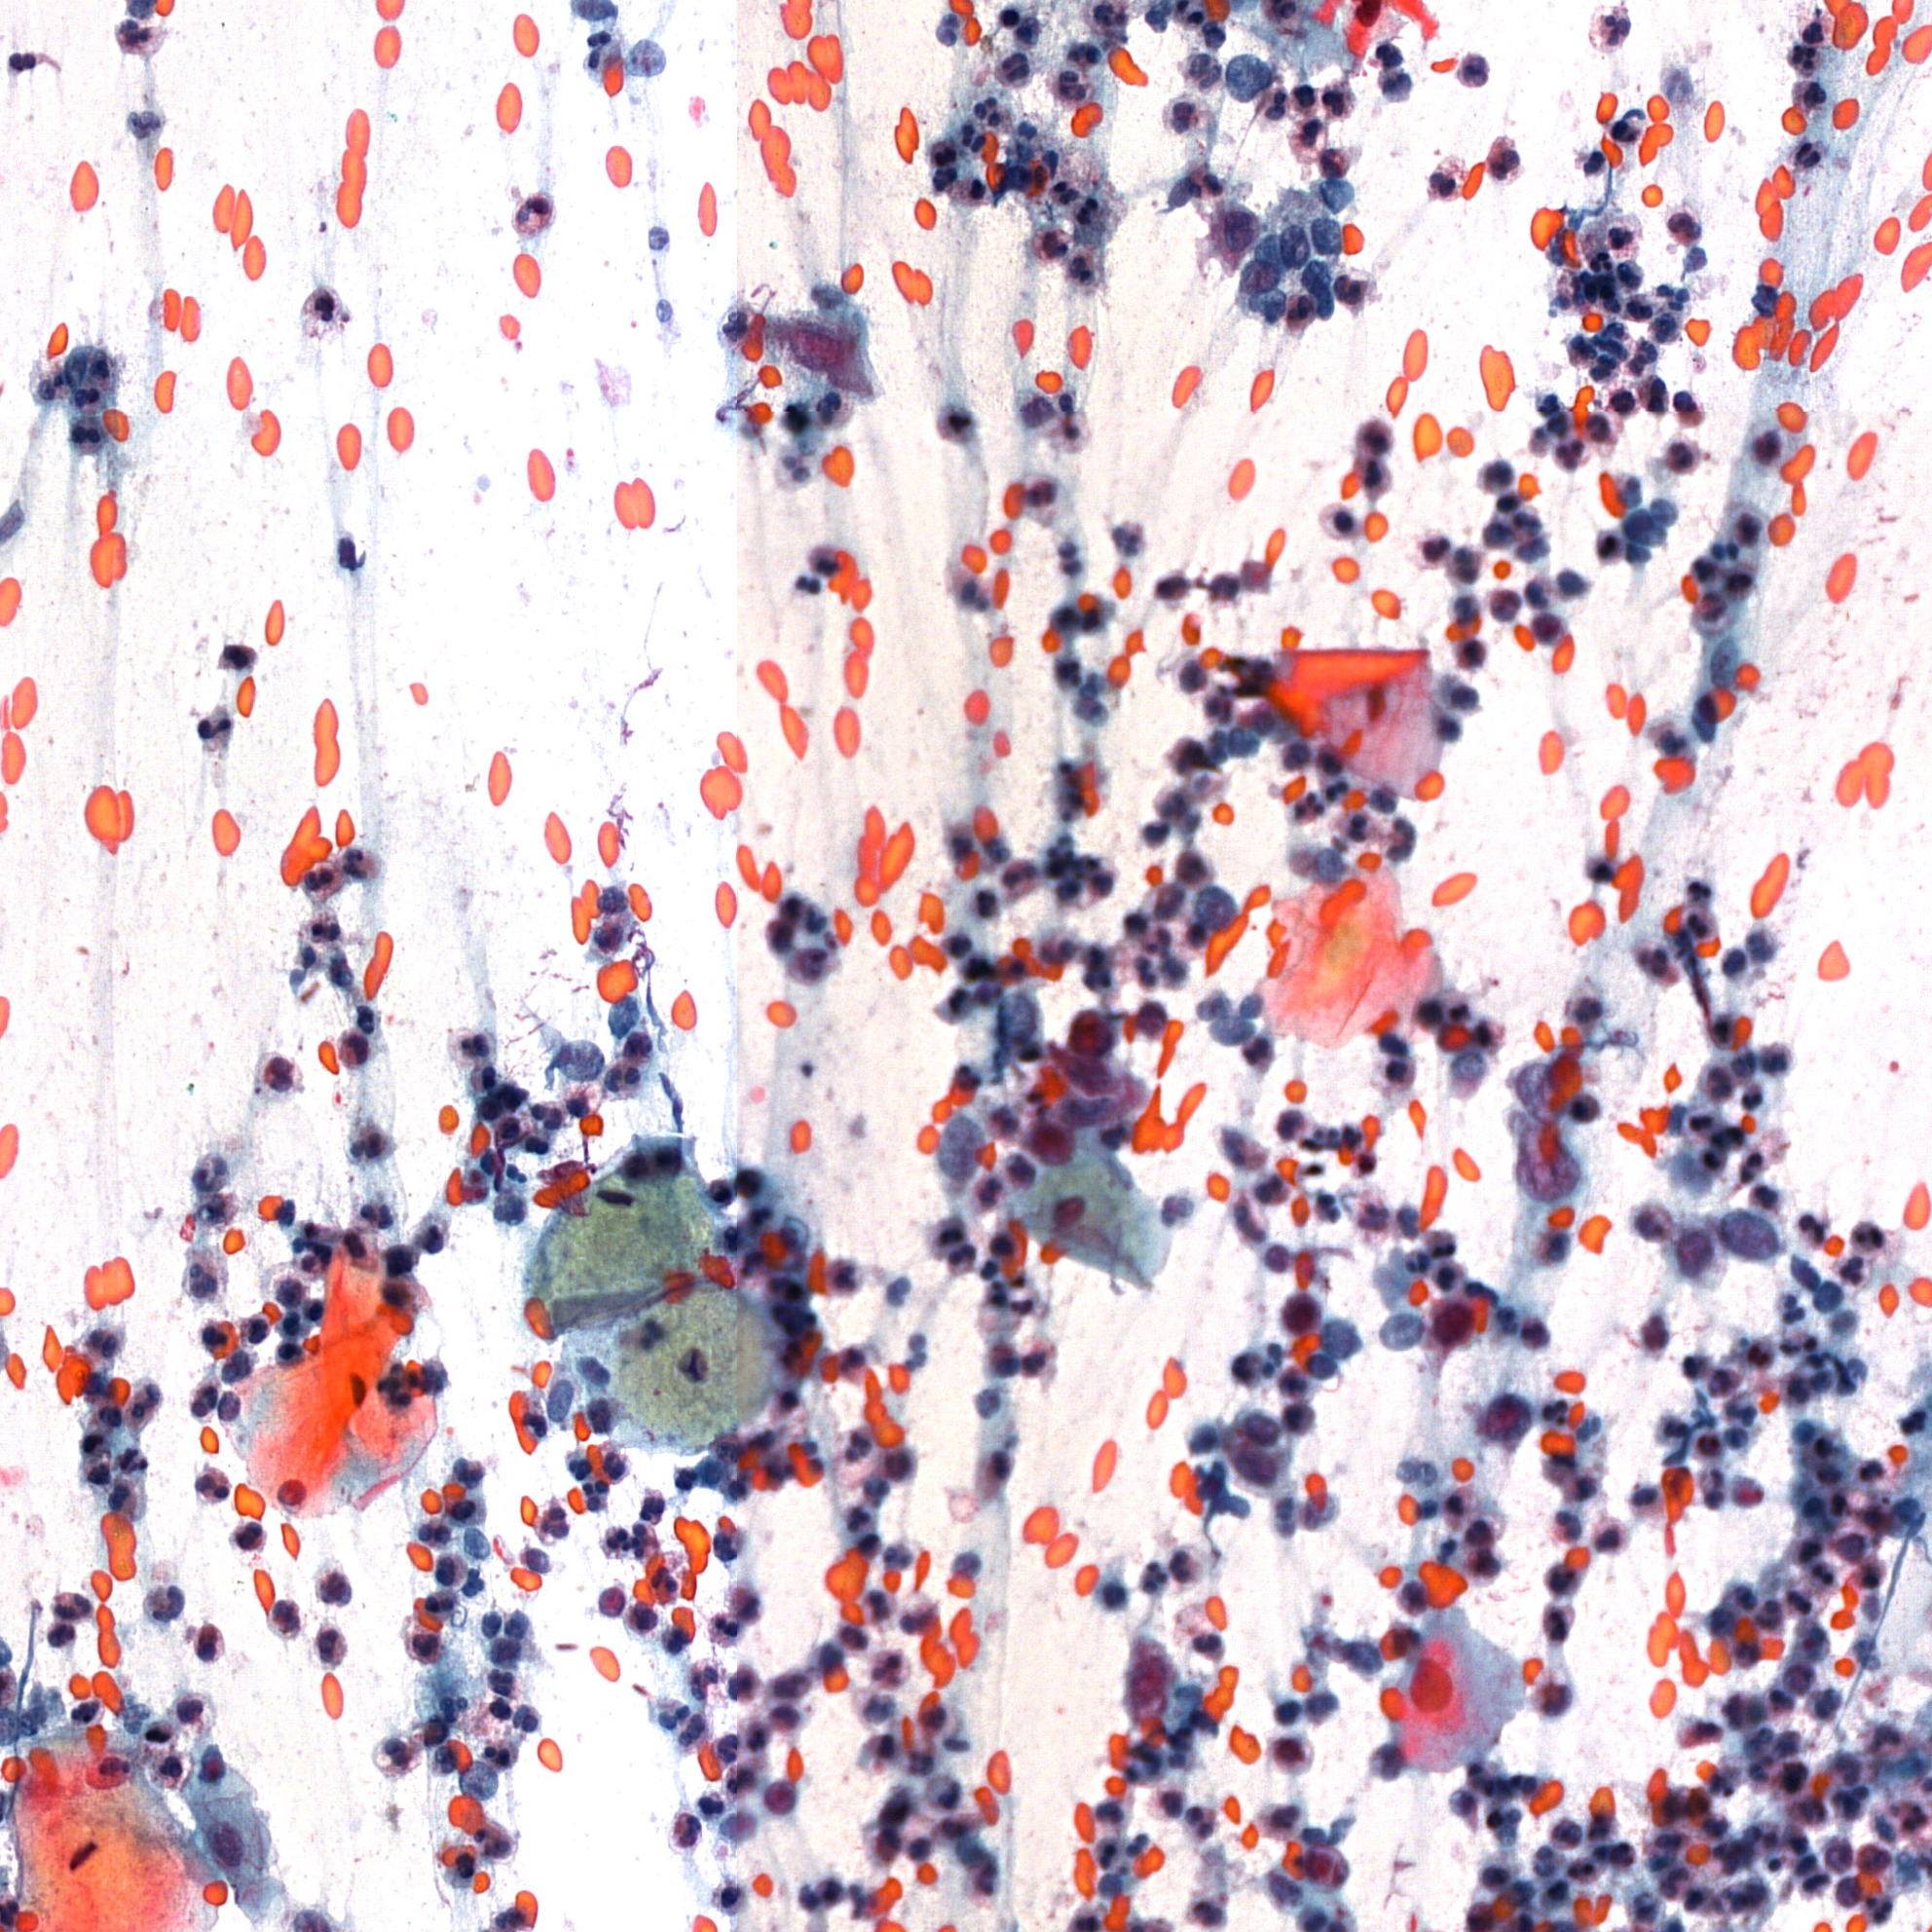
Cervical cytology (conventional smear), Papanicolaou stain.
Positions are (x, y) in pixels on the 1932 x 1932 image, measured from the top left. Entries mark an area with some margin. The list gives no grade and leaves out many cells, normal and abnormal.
Epithelial cell abnormality: (1288, 266); (1354, 968); (1692, 1150); (1426, 1677)
Normal cells (NILM): (339, 1374)